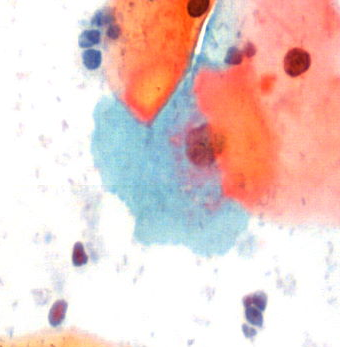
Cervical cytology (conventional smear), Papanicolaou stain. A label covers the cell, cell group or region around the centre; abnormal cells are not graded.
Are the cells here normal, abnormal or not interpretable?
No epithelial abnormality (NILM).